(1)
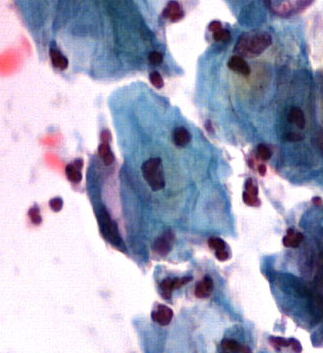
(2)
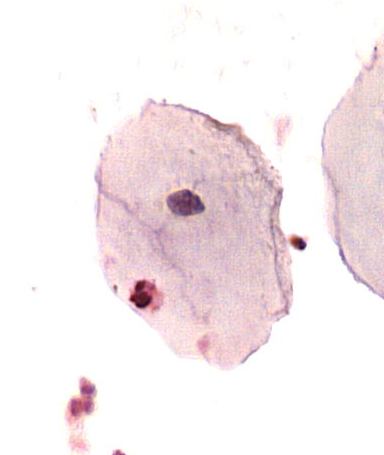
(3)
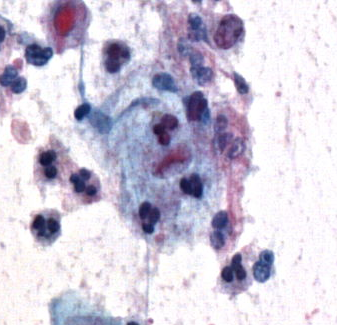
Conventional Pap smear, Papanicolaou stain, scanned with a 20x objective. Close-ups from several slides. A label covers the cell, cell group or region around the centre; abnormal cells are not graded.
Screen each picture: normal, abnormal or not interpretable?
Image 1: negative for intraepithelial lesion or malignancy (NILM)
Image 2: negative for intraepithelial lesion or malignancy (NILM)
Image 3: unsuitable for assessment